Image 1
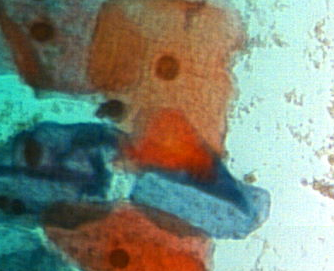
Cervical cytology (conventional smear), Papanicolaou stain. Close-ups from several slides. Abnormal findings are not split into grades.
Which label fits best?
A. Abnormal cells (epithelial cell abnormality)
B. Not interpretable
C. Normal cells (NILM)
C. Normal cells (NILM)
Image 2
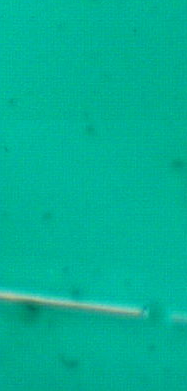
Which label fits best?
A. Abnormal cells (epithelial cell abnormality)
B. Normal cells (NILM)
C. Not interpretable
C. Not interpretable
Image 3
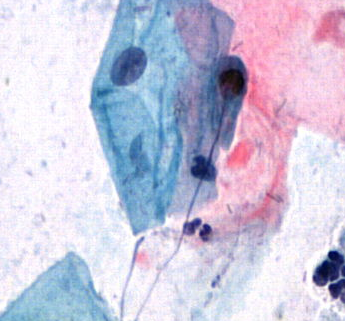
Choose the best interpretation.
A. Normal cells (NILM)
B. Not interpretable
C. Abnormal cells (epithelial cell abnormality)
A. Normal cells (NILM)